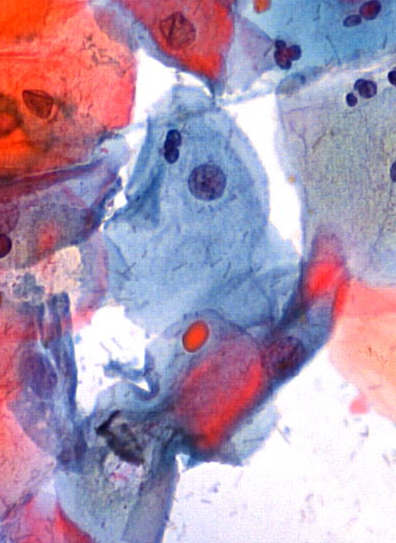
Papanicolaou-stained cervical smear.
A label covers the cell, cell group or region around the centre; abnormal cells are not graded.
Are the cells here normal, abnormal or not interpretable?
Interpretation: no epithelial abnormality (NILM).